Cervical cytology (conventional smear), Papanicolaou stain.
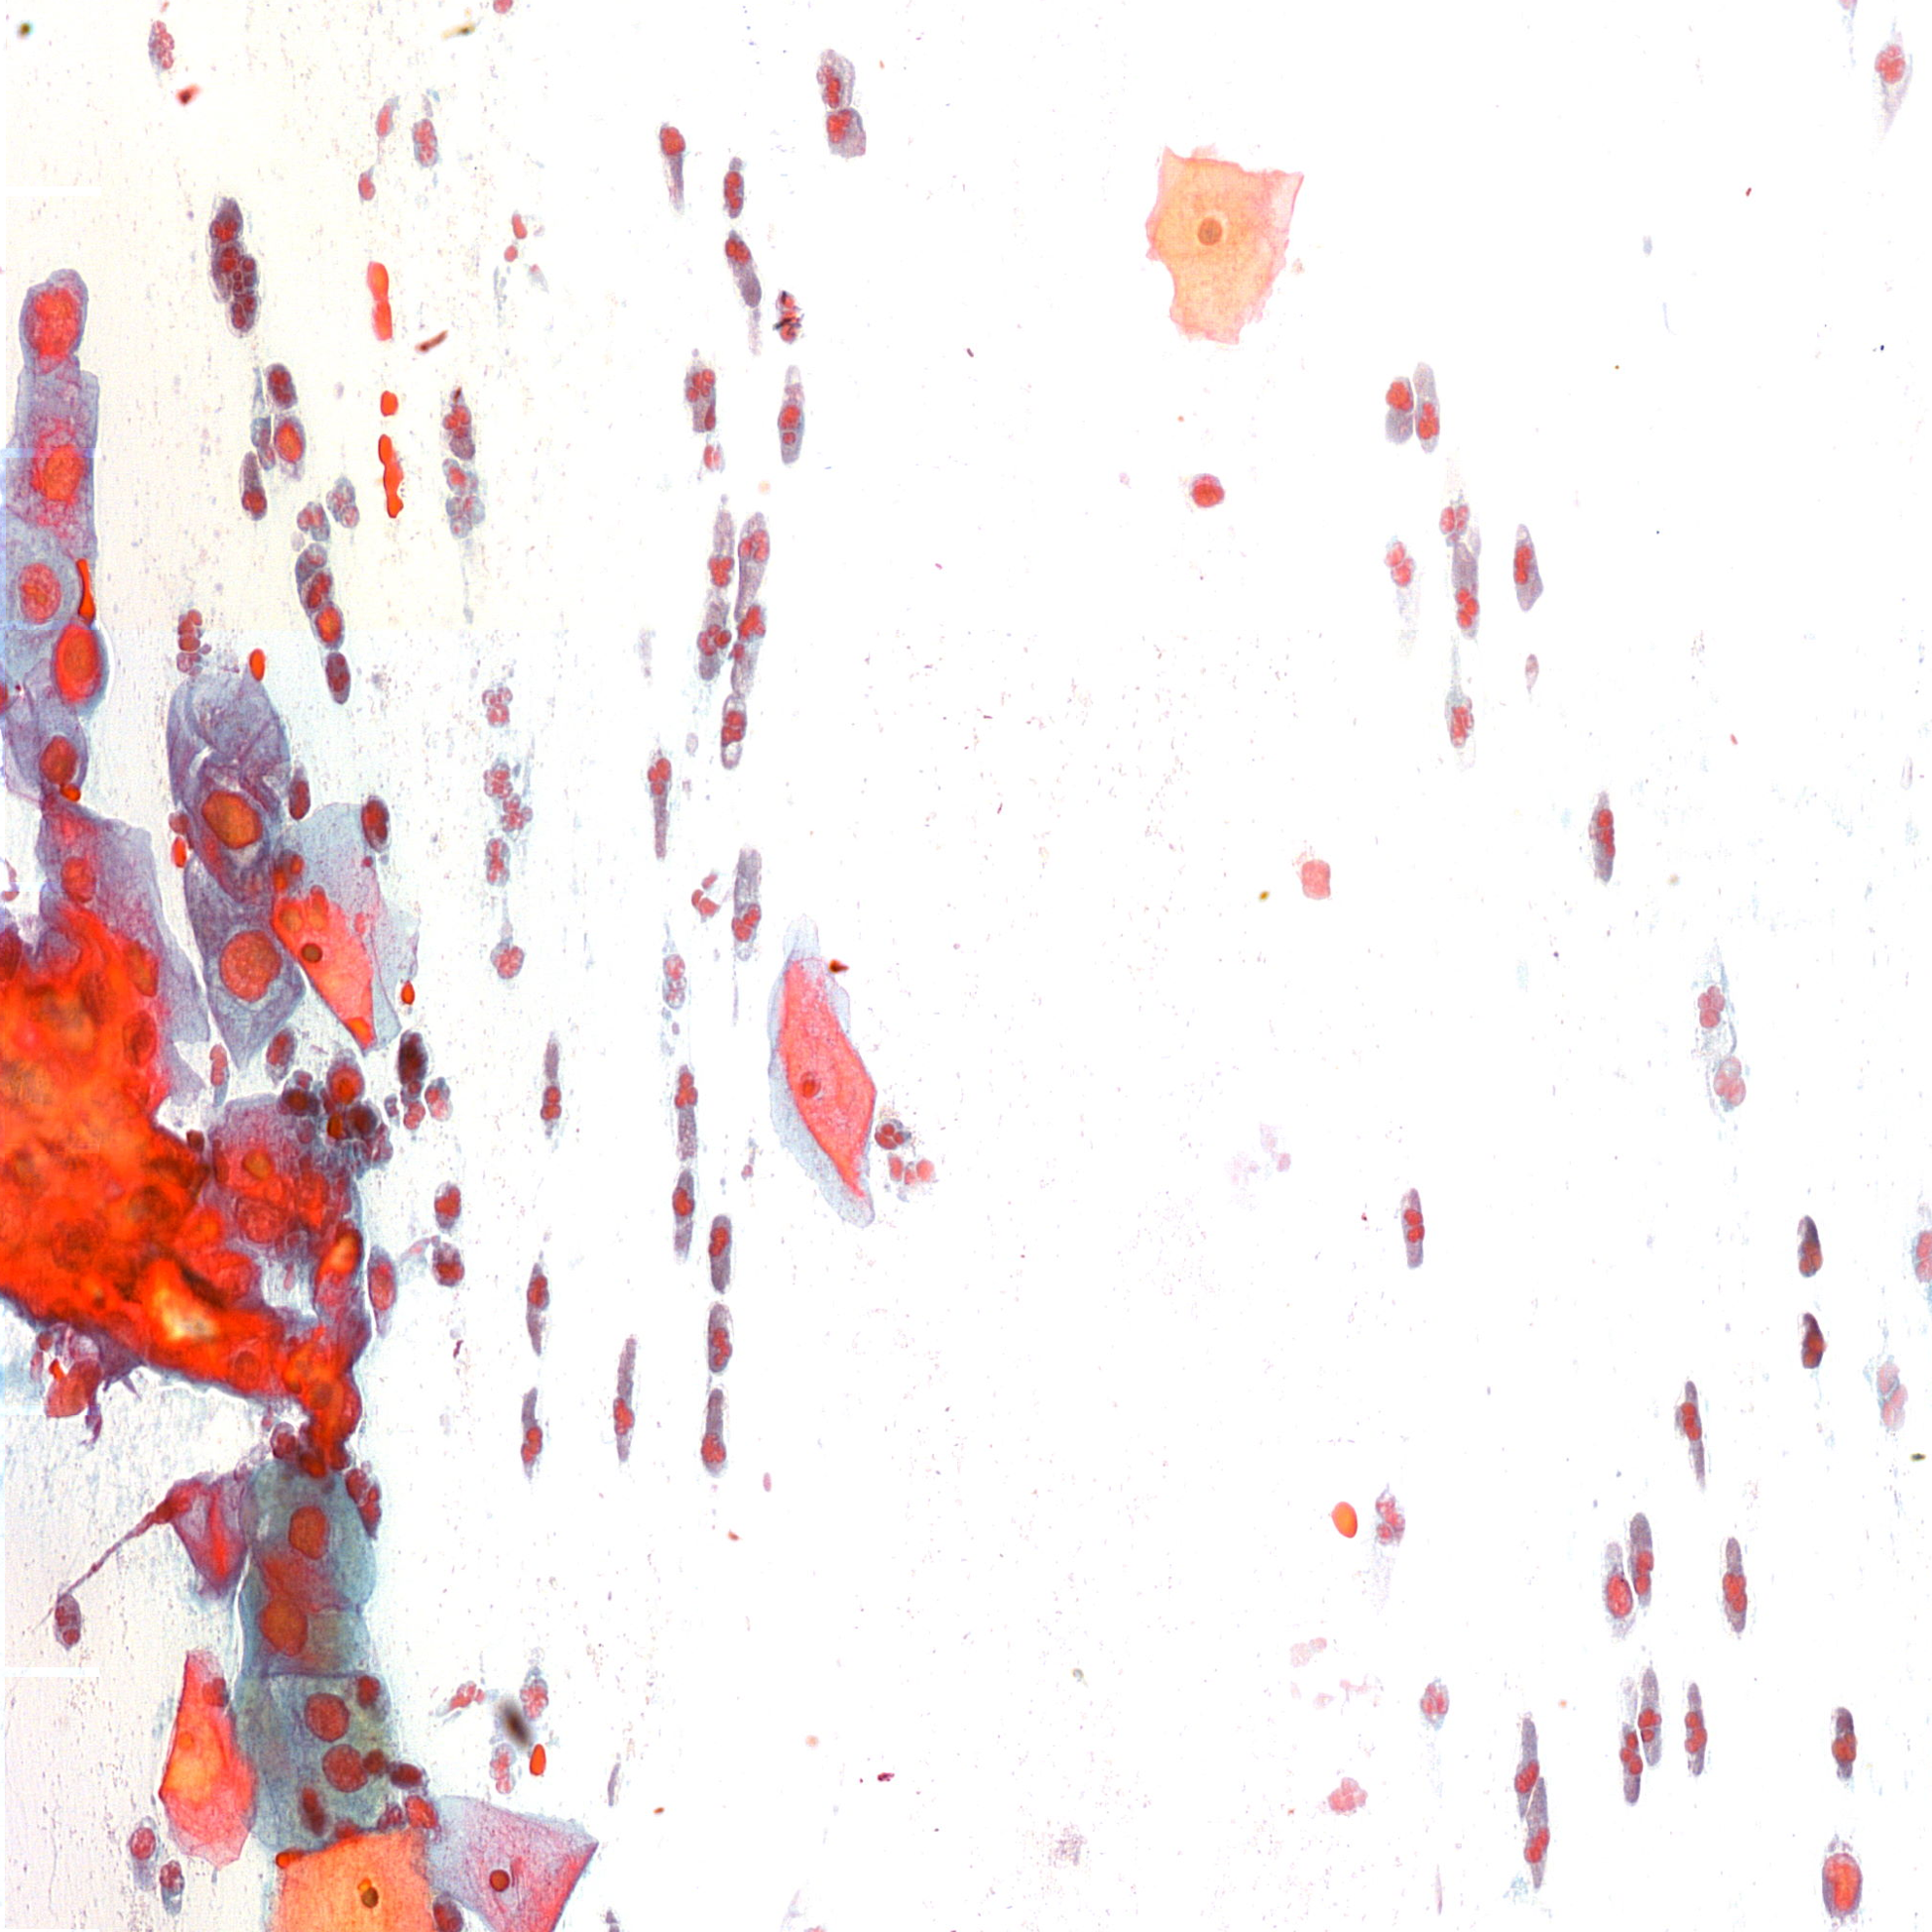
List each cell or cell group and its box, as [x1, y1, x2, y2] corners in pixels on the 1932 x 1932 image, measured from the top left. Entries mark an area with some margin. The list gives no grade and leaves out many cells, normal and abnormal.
1. Abnormal epithelial cells: [0, 477, 209, 783]
2. Abnormal epithelial cells: [80, 615, 493, 1111]
3. Abnormal epithelial cells: [79, 1385, 456, 1762]
4. Abnormal epithelial cells: [62, 1597, 364, 1930]